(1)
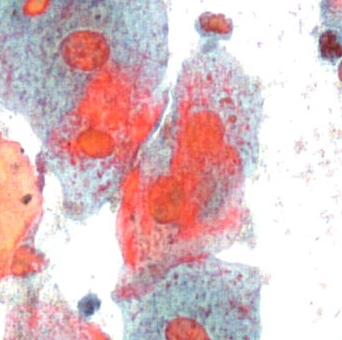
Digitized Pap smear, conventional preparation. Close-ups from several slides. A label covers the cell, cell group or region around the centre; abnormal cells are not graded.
Not interpretable.
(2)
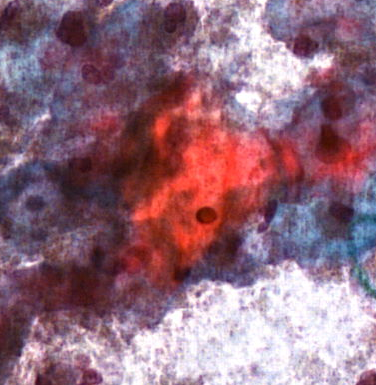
Seen here: no epithelial abnormality (NILM).
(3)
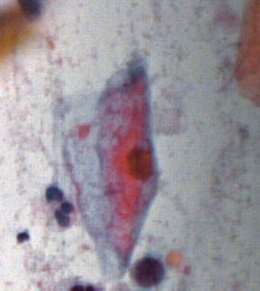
Not interpretable.
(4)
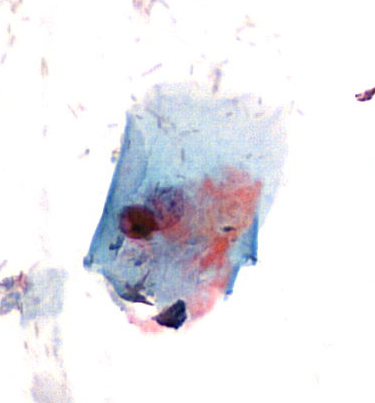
Interpretation: no epithelial abnormality (NILM).
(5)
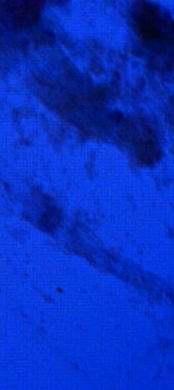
Seen here: not interpretable.